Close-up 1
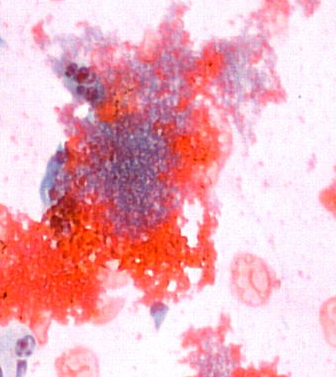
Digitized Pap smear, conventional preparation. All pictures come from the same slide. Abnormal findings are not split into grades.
Interpretation: not interpretable.
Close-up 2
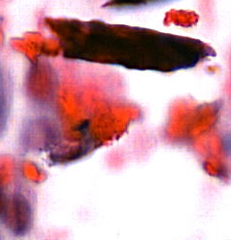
Read as not interpretable.